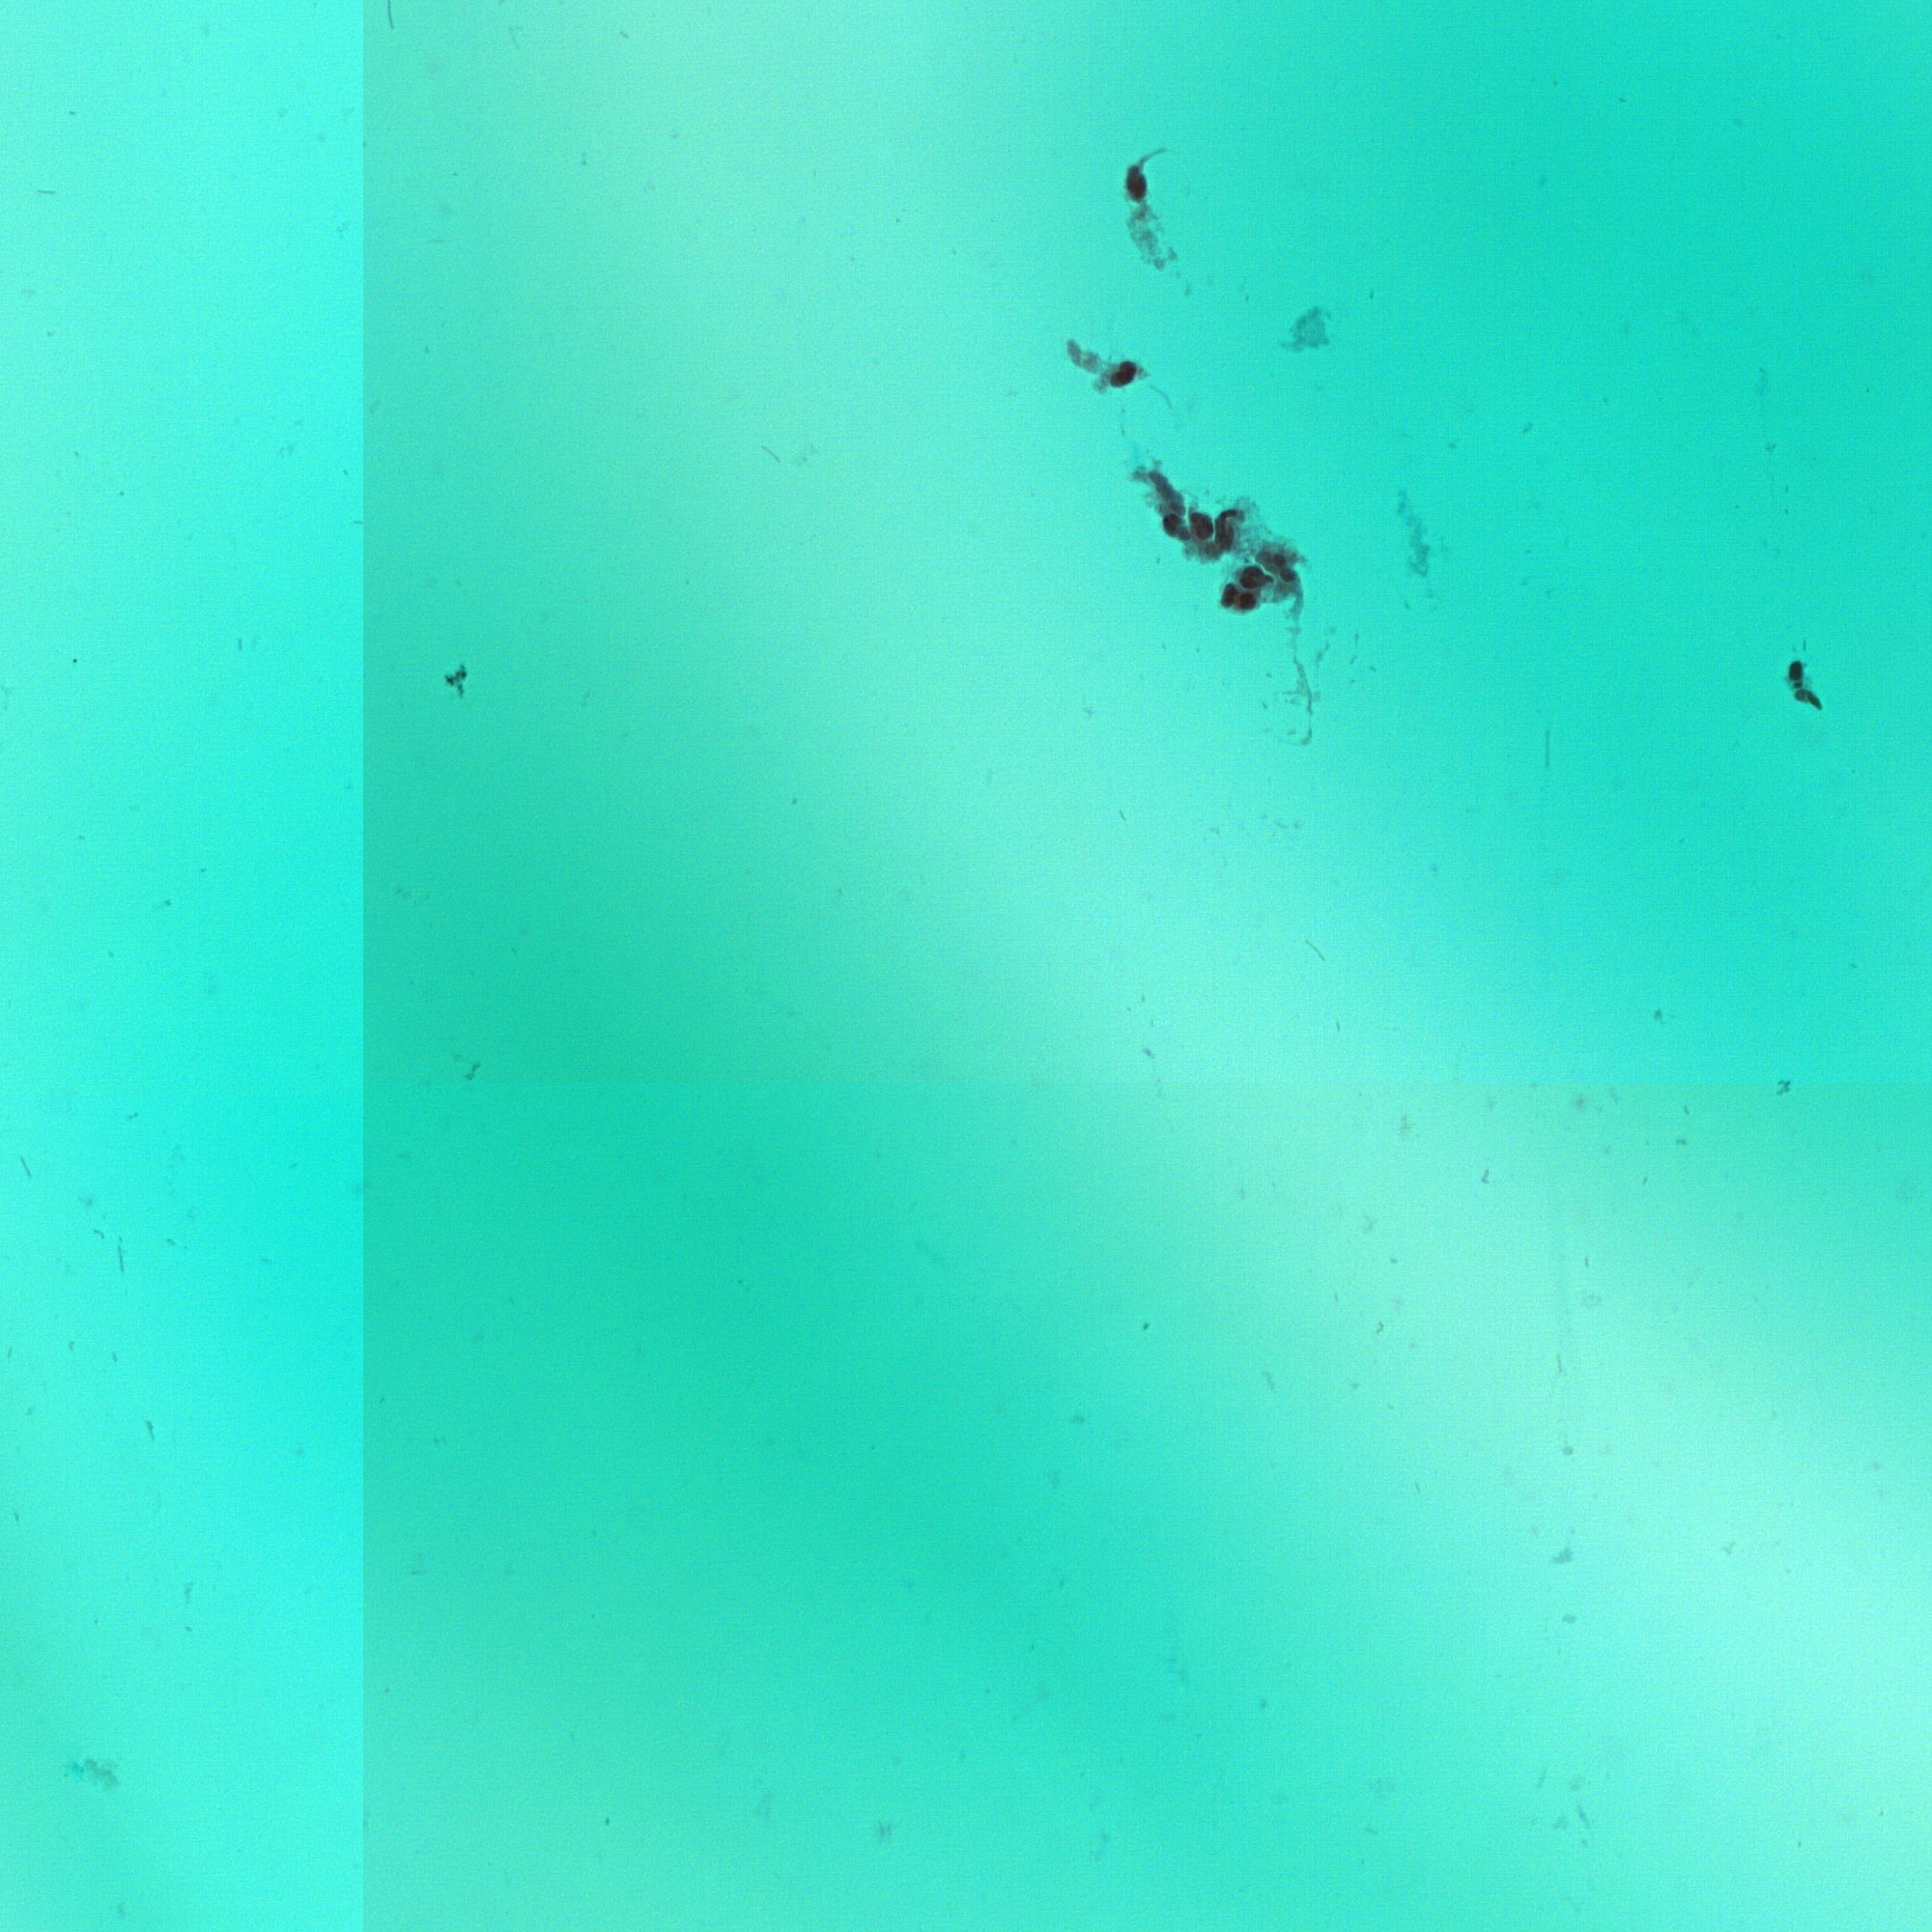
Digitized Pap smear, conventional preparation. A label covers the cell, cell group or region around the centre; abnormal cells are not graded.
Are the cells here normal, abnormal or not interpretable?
Seen here: not interpretable.